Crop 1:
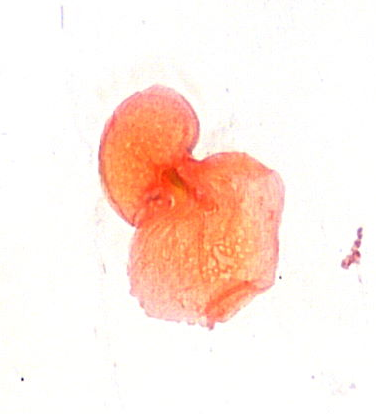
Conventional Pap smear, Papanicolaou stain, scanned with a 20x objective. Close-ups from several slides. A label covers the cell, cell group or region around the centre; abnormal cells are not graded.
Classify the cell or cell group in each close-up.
Not suitable for evaluation.
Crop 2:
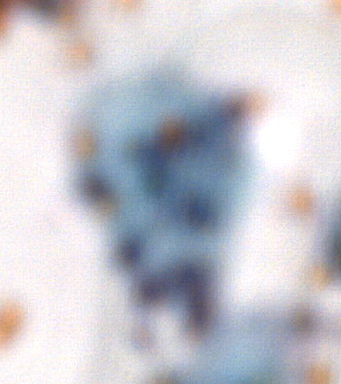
Classified as not suitable for evaluation.
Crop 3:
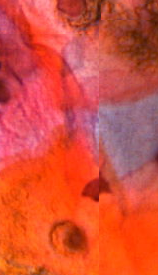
Classified as not suitable for evaluation.
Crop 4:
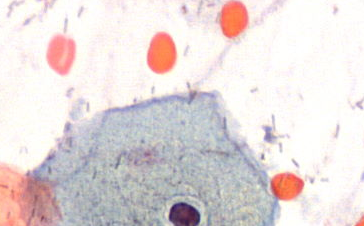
Read as not suitable for evaluation.
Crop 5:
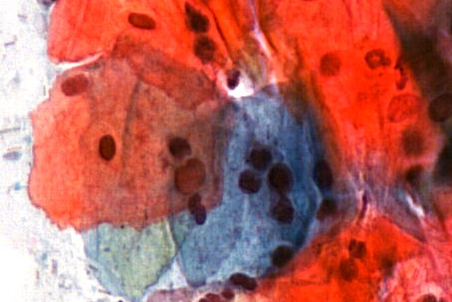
Seen here: no epithelial abnormality (NILM).